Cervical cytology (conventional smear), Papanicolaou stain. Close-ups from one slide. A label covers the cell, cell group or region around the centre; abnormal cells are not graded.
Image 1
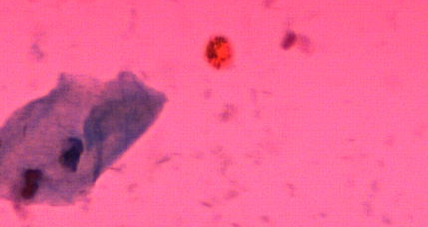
Screening result: unsuitable for assessment
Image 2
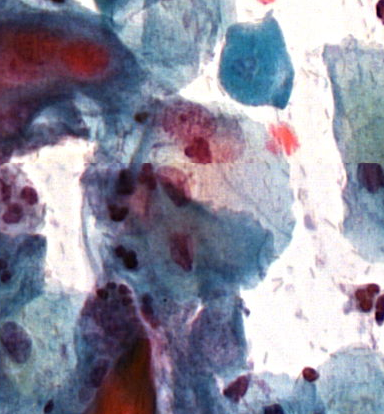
Screening result: abnormal cells (epithelial cell abnormality)
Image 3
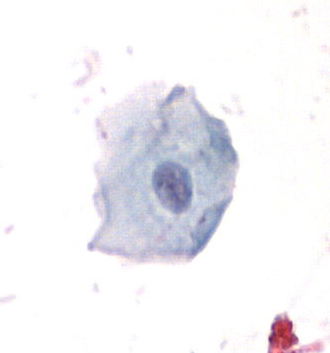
Screening result: normal cells (NILM)
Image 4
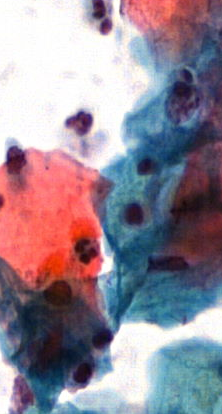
Screening result: normal cells (NILM)